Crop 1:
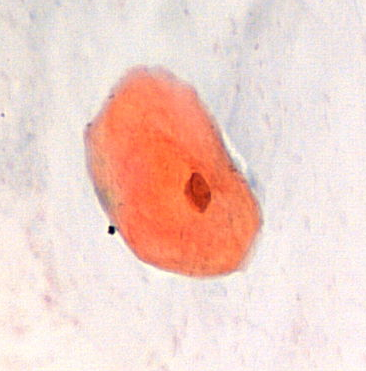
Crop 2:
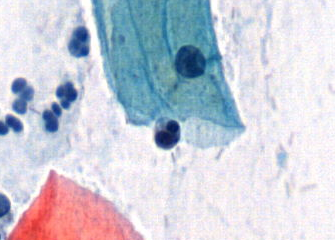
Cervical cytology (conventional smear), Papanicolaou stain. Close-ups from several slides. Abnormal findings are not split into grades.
{"crop_1": "normal cells (NILM)", "crop_2": "normal cells (NILM)"}